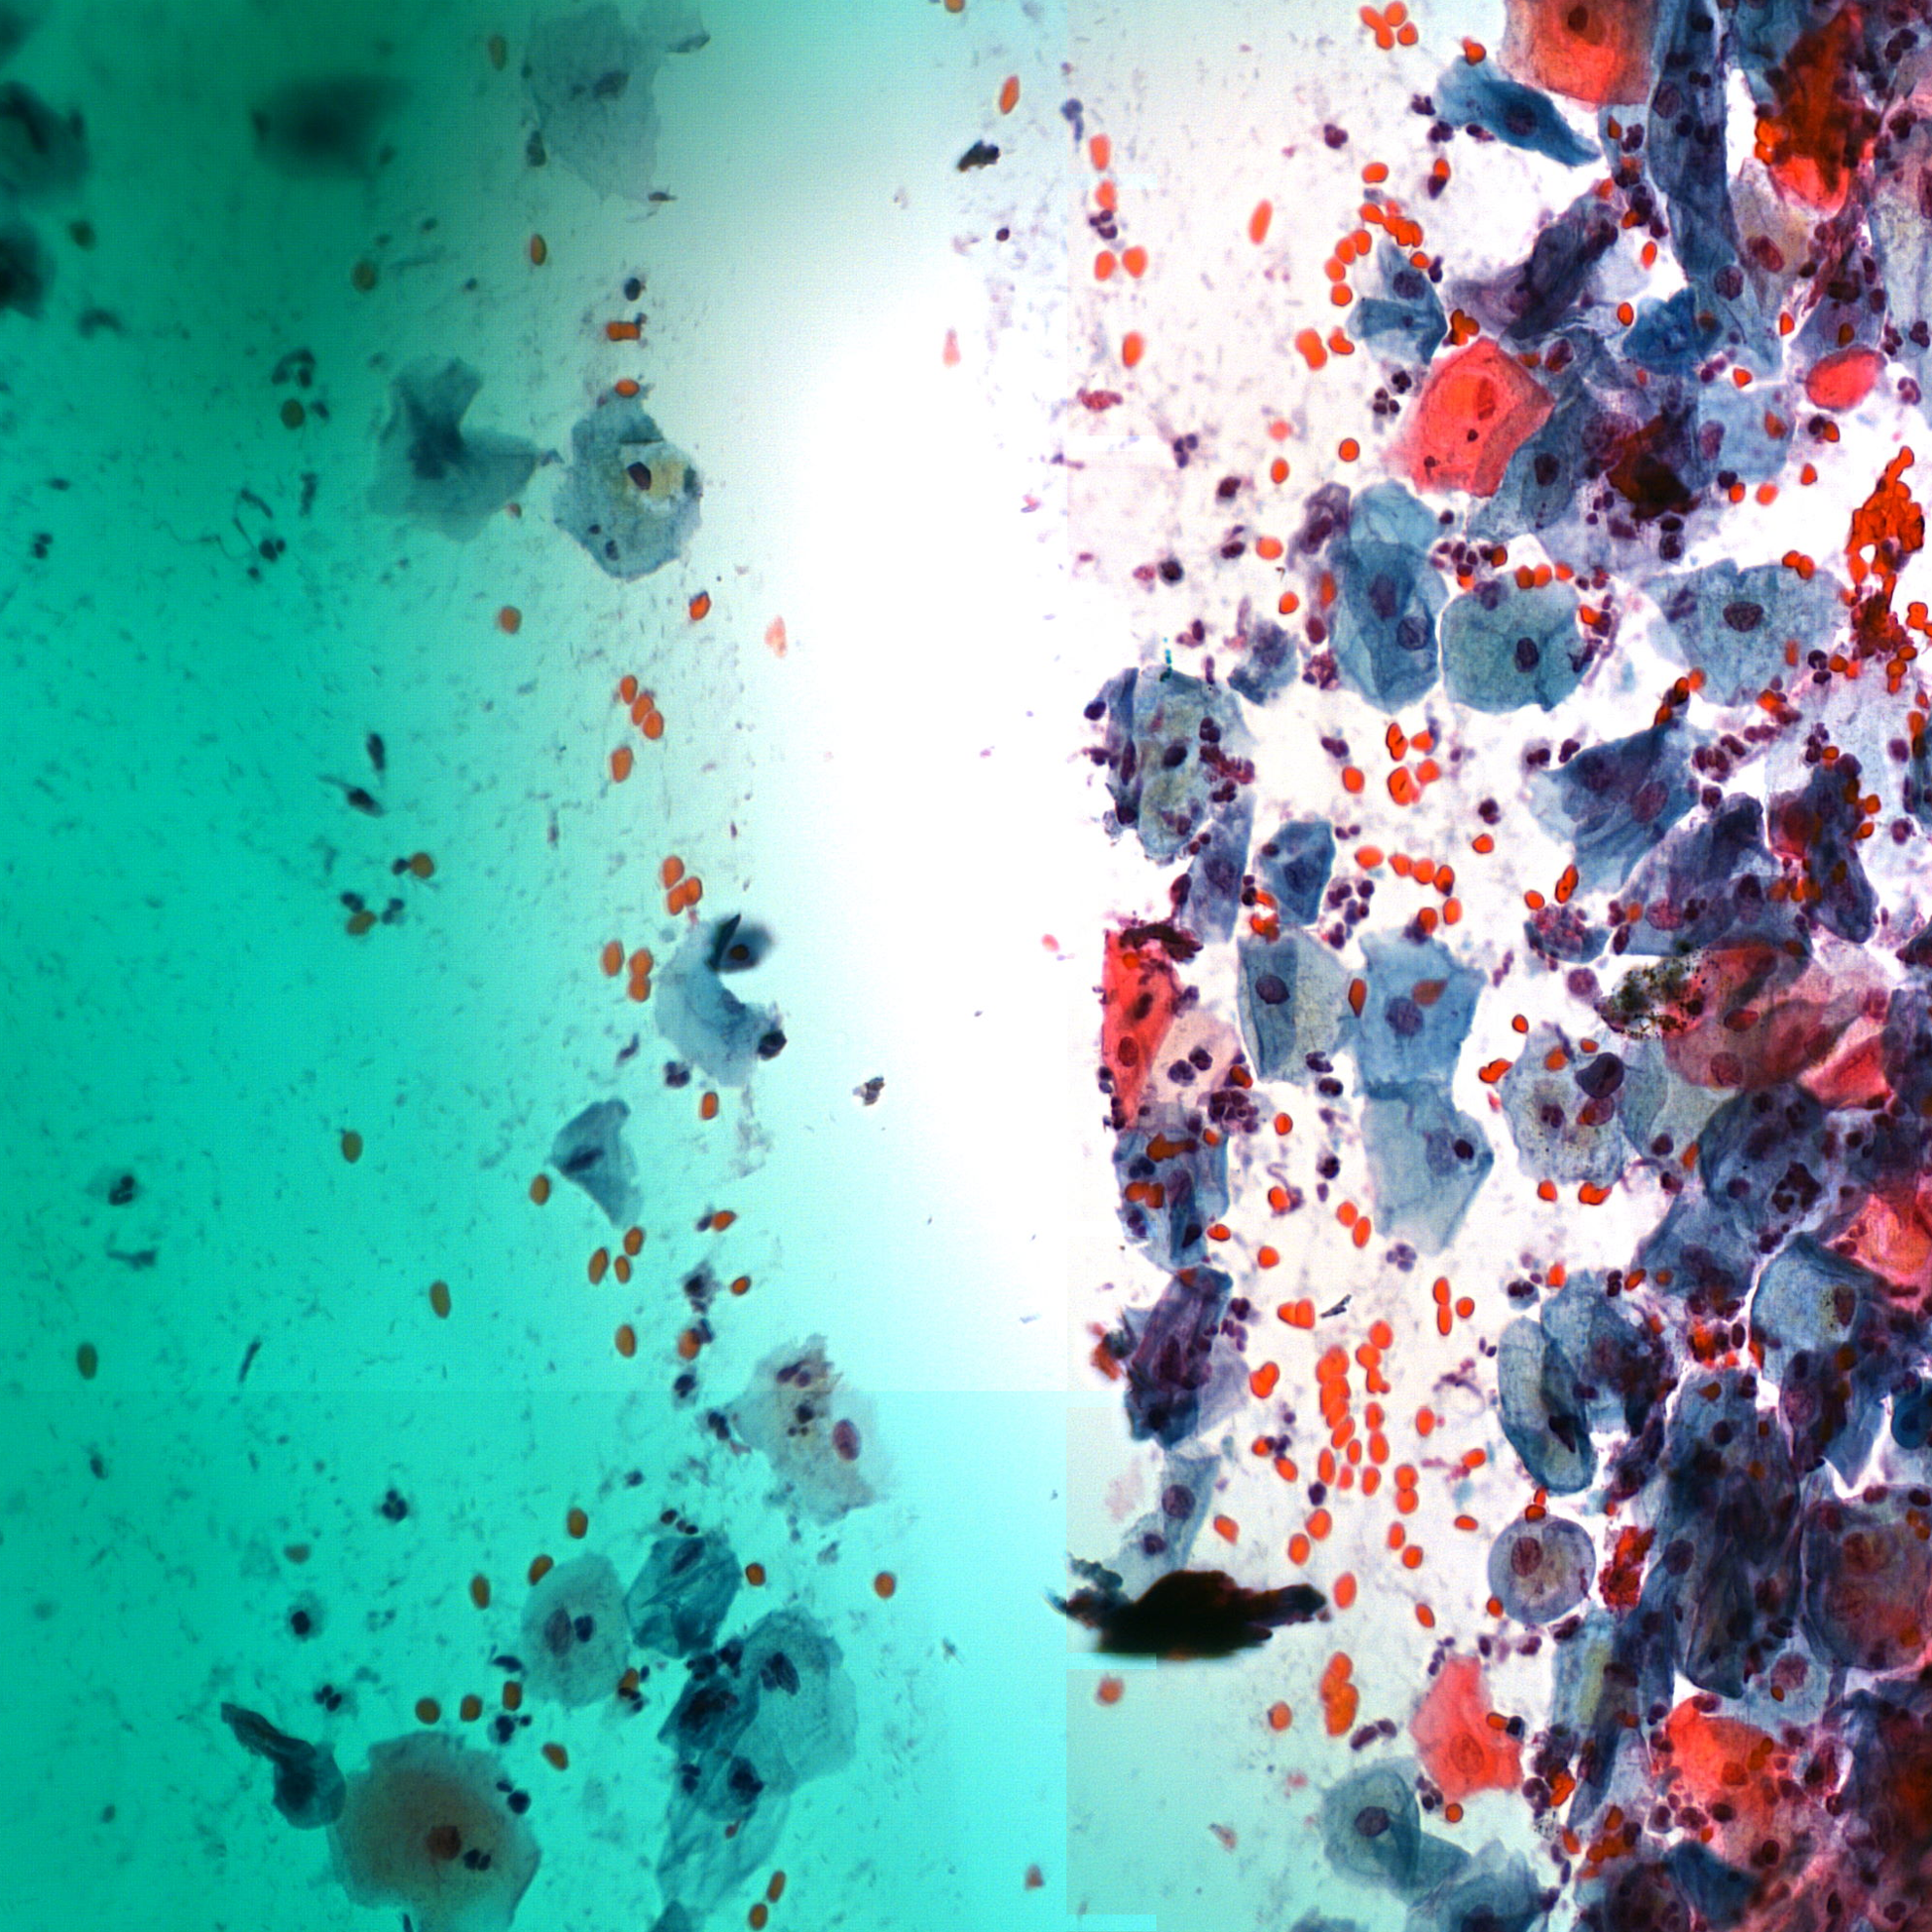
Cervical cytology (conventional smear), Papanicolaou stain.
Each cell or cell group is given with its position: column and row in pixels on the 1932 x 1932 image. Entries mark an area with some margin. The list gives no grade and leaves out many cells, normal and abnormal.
Abnormal cells (epithelial cell abnormality): column 1617, row 792; column 1577, row 1384
Negative for intraepithelial lesion or malignancy (NILM): column 608, row 486; column 1750, row 632; column 1178, row 763; column 1541, row 1571